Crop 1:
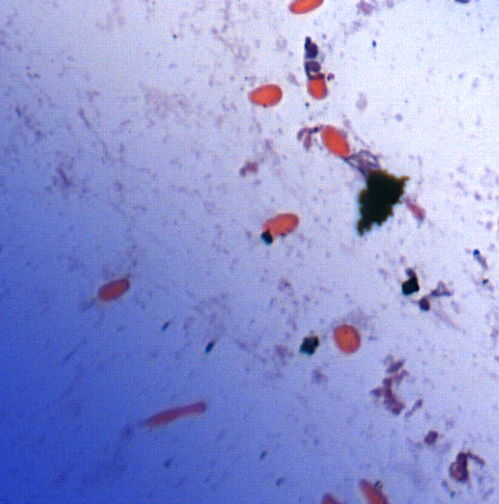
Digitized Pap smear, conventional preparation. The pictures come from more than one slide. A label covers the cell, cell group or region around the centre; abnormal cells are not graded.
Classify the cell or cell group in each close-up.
Interpretation: not interpretable.
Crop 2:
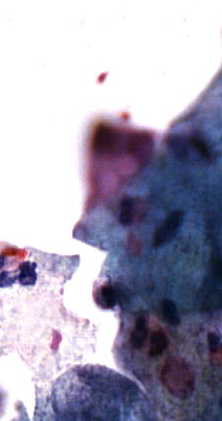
Read as no epithelial abnormality (NILM).
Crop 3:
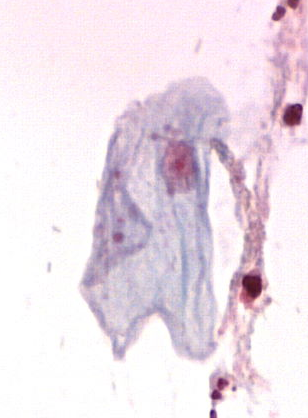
Classified as no epithelial abnormality (NILM).
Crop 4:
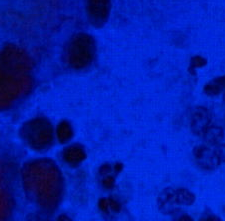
Seen here: not interpretable.